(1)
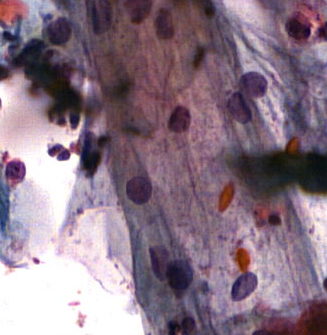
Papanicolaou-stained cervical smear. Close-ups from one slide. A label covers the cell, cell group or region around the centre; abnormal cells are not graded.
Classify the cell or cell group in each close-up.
Seen here: negative for intraepithelial lesion or malignancy (NILM).
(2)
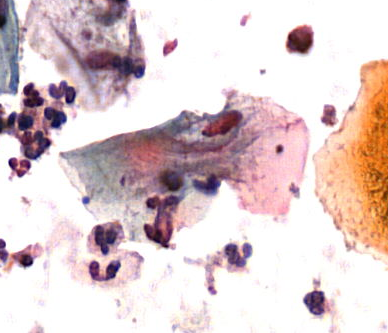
Classified as negative for intraepithelial lesion or malignancy (NILM).
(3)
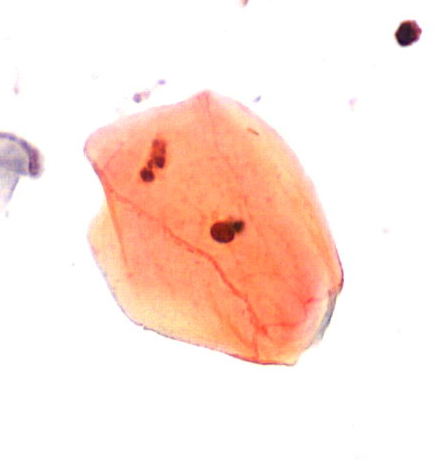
Read as negative for intraepithelial lesion or malignancy (NILM).
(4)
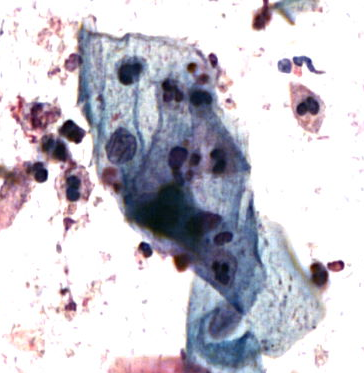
Negative for intraepithelial lesion or malignancy (NILM).
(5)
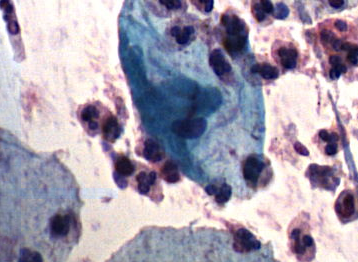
Negative for intraepithelial lesion or malignancy (NILM).